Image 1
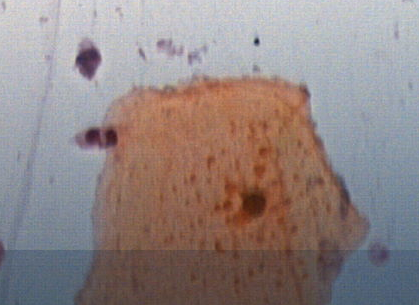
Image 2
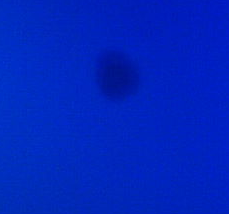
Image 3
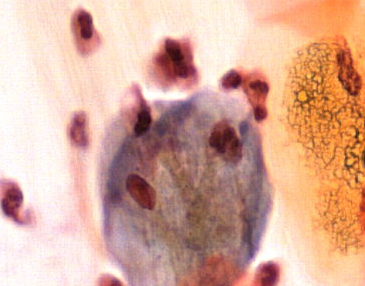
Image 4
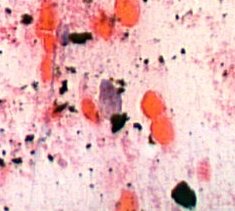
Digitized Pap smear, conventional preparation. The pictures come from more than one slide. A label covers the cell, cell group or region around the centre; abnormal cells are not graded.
Image 1: no epithelial abnormality (NILM)
Image 2: not suitable for evaluation
Image 3: no epithelial abnormality (NILM)
Image 4: not suitable for evaluation